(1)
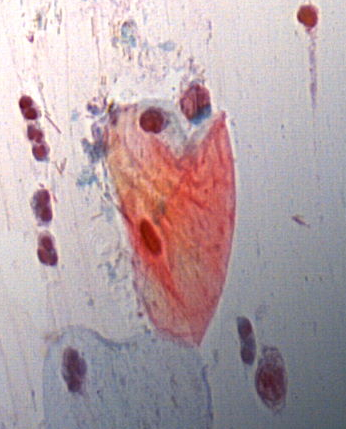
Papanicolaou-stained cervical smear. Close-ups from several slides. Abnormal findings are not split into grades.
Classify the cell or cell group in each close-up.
Read as normal, NILM.
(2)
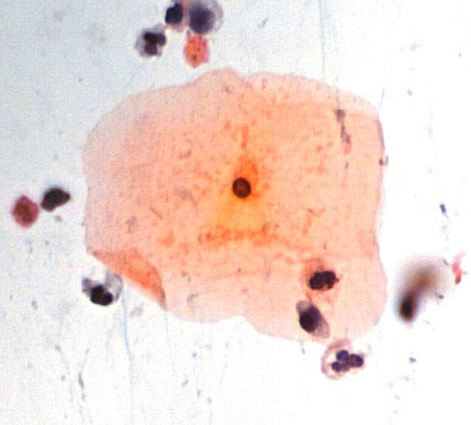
Normal, NILM.